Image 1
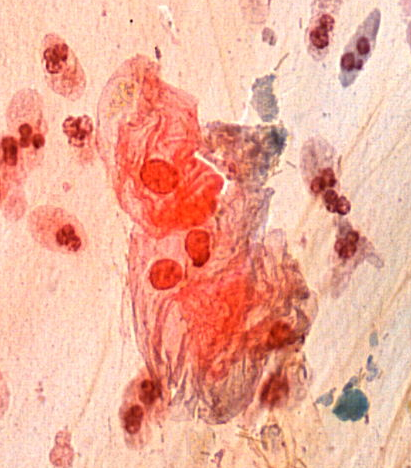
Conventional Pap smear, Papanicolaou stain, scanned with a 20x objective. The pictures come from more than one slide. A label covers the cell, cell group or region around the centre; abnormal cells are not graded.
Seen here: epithelial cell abnormality.
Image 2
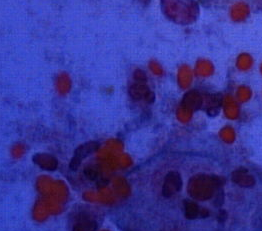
Interpretation: unsuitable for assessment.
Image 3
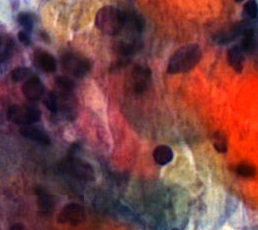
Read as unsuitable for assessment.
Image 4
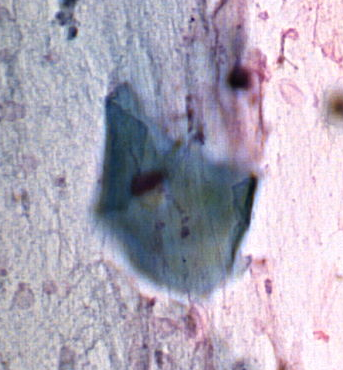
Read as unsuitable for assessment.
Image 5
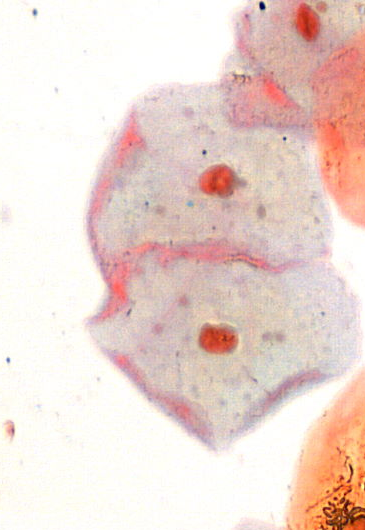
Read as unsuitable for assessment.